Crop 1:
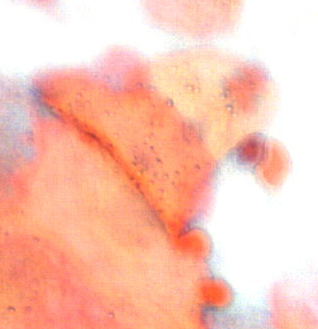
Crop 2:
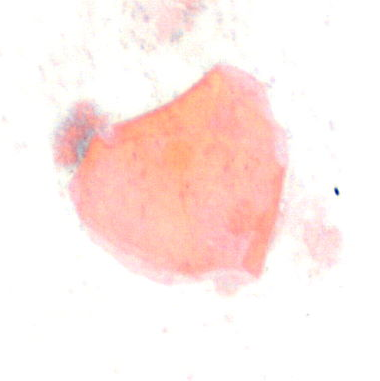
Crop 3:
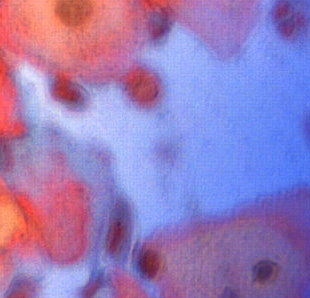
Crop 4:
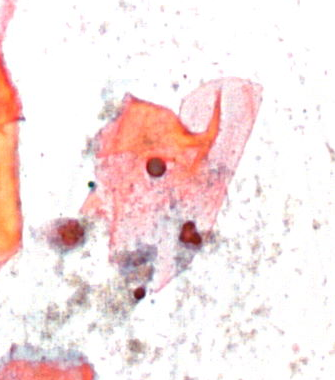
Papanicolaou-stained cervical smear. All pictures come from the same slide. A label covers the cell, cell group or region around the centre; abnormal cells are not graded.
Crop 1: not suitable for evaluation
Crop 2: not suitable for evaluation
Crop 3: not suitable for evaluation
Crop 4: negative for intraepithelial lesion or malignancy (NILM)